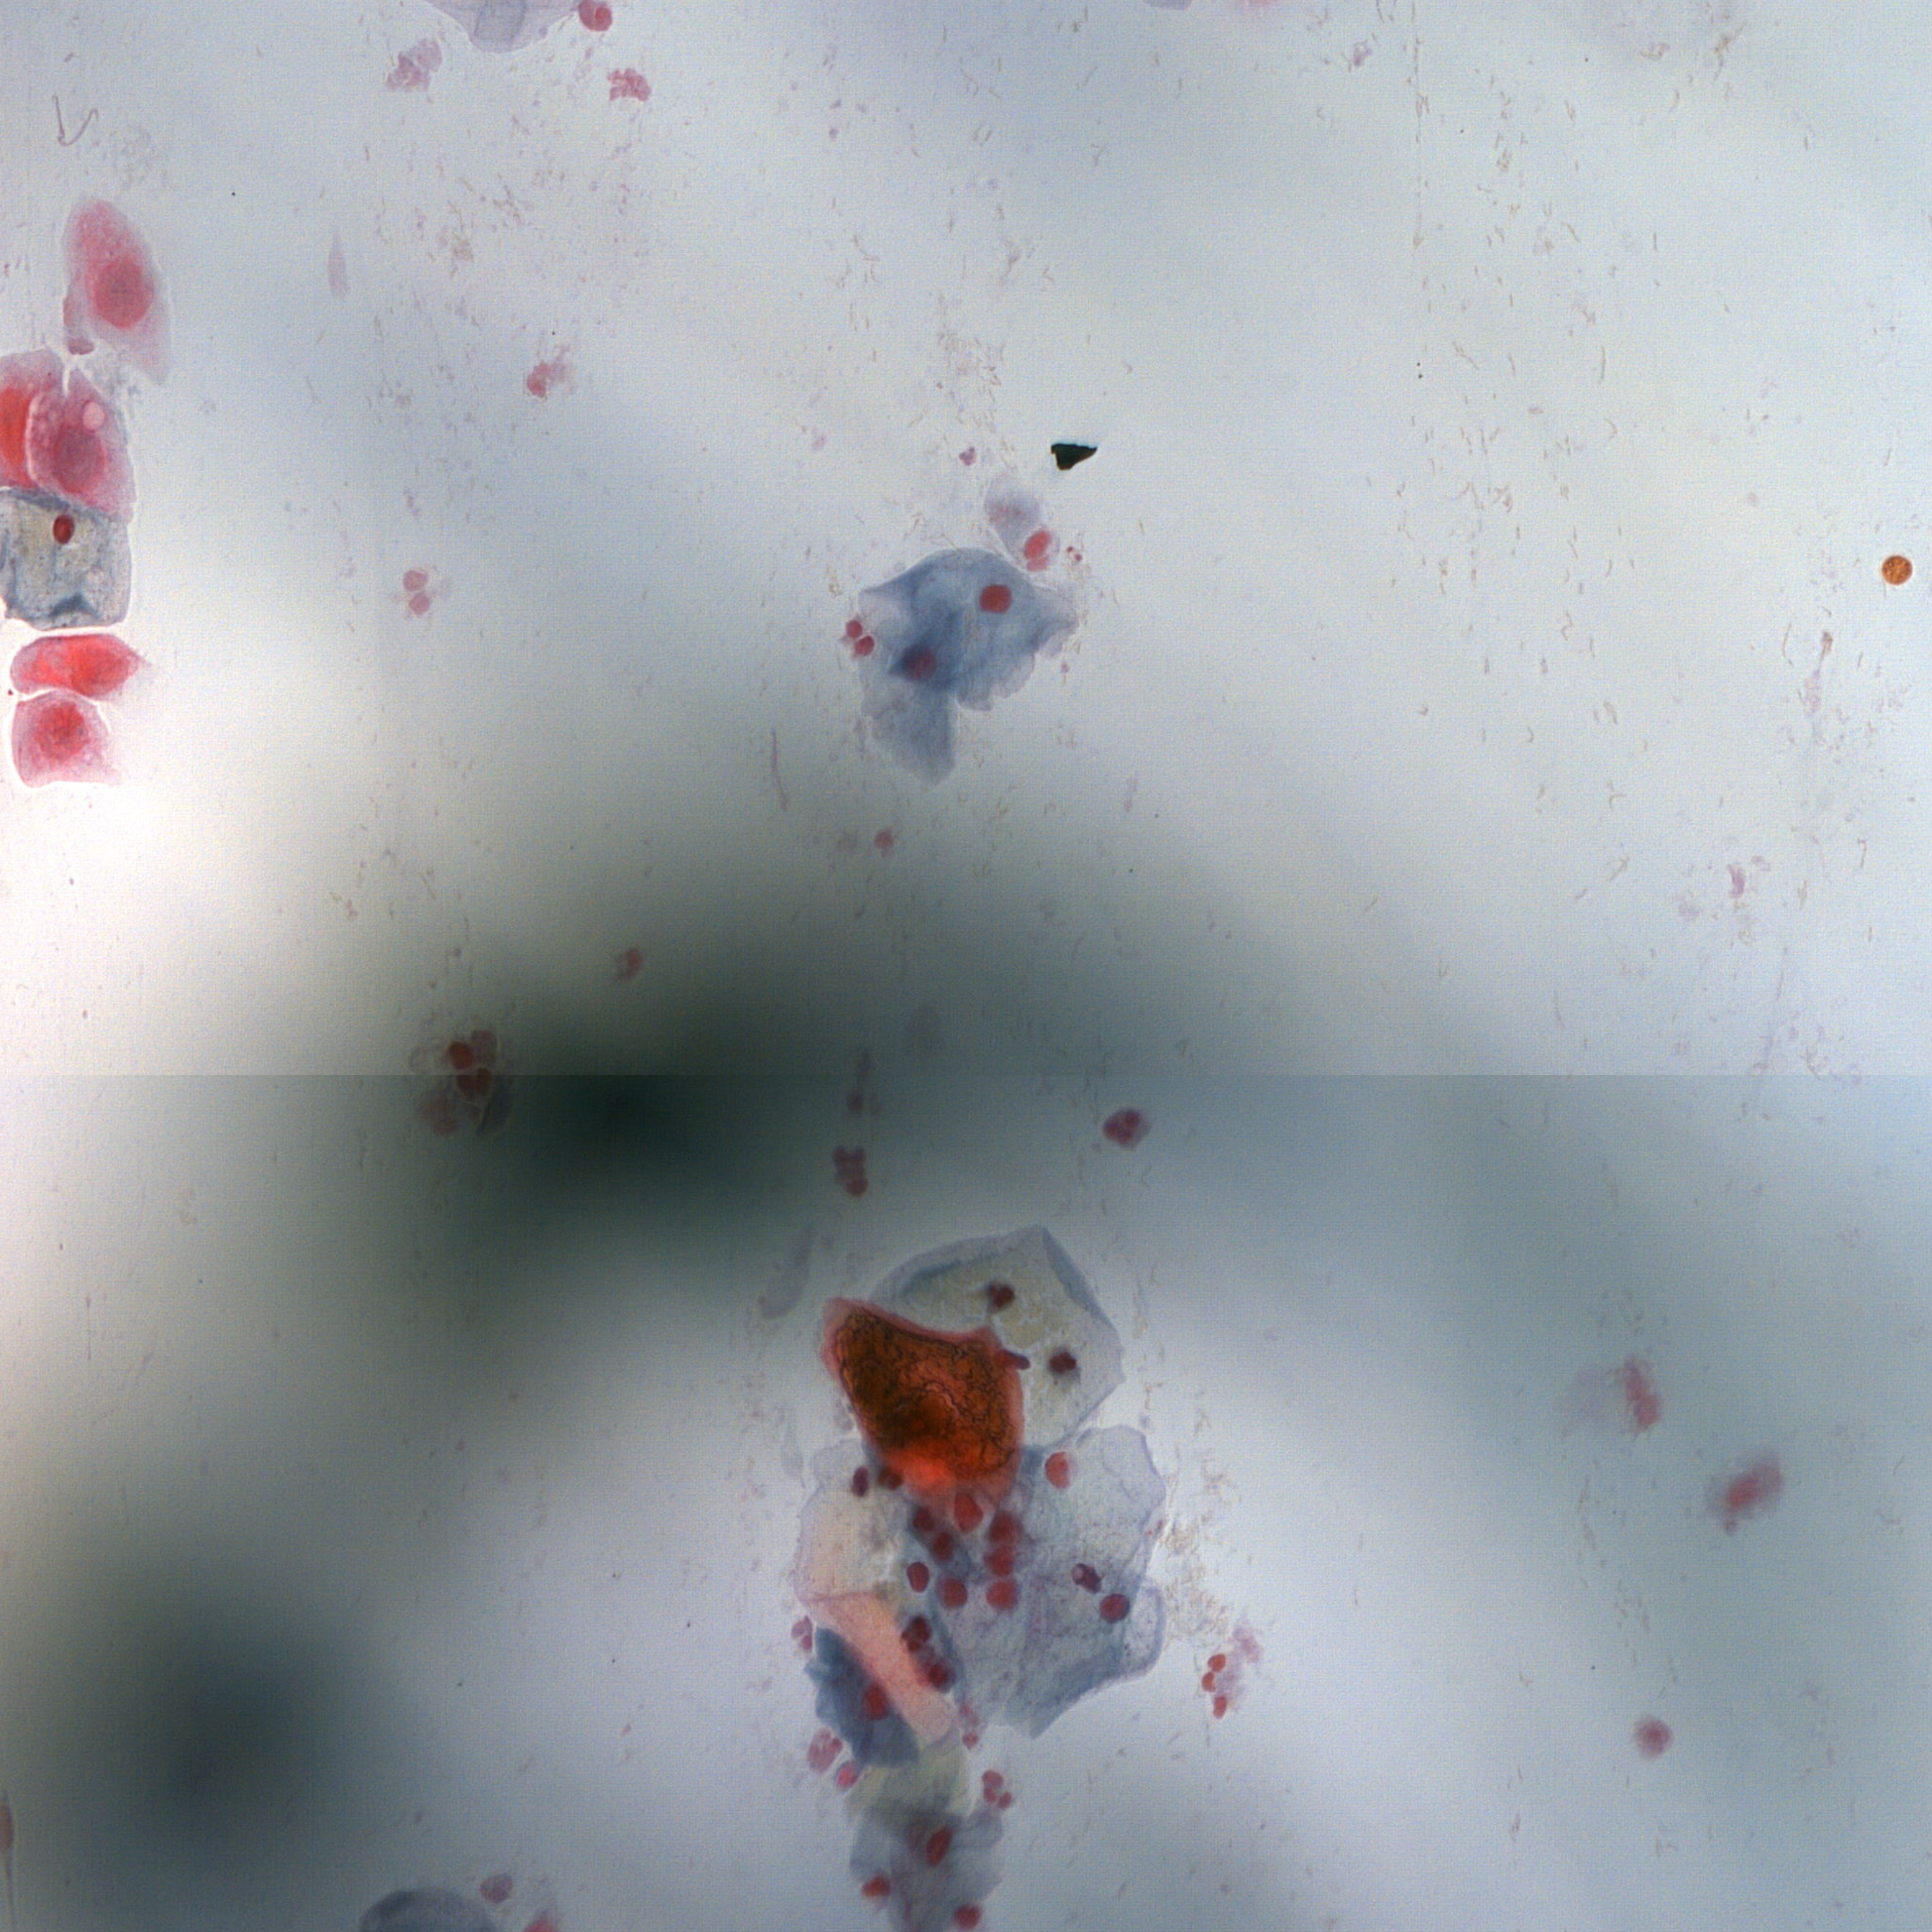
Papanicolaou-stained cervical smear.
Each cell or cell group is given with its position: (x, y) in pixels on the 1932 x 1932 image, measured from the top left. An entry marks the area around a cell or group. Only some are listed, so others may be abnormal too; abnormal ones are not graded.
Abnormal cells (epithelial cell abnormality): (85, 290); (60, 454); (60, 712)
Negative for intraepithelial lesion or malignancy (NILM): (938, 632)